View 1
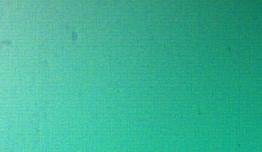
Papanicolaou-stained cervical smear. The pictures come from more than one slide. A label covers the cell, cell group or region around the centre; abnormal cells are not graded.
Classified as not suitable for evaluation.
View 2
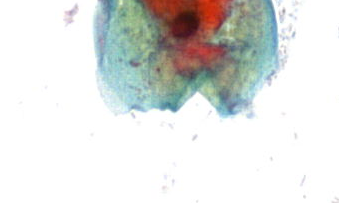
Seen here: not suitable for evaluation.
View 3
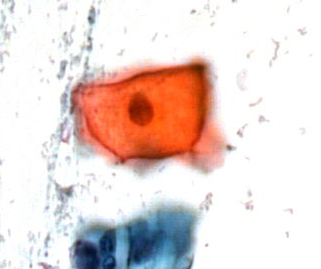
Classified as normal cells (NILM).
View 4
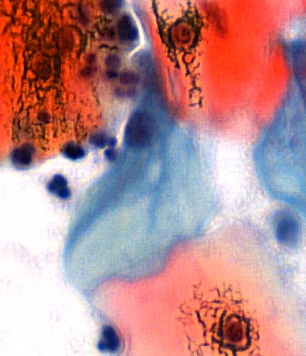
Read as not suitable for evaluation.
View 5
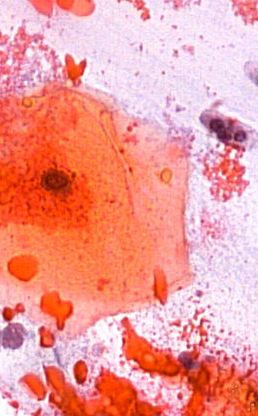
Normal cells (NILM).